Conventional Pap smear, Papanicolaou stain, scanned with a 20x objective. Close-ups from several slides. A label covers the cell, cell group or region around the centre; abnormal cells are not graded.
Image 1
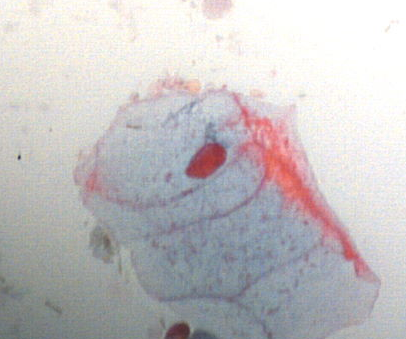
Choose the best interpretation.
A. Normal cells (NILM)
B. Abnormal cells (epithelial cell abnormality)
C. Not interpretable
A. Normal cells (NILM)
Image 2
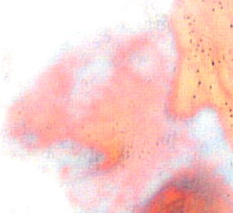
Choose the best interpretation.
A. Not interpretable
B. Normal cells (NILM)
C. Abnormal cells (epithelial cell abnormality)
A. Not interpretable
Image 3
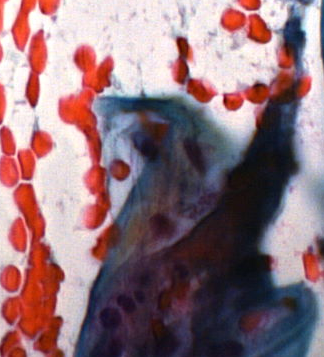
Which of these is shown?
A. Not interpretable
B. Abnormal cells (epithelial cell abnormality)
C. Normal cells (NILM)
C. Normal cells (NILM)